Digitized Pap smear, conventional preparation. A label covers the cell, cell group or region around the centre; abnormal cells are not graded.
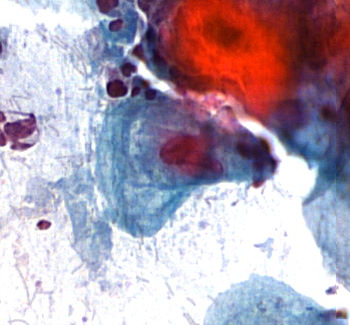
Normal, NILM.